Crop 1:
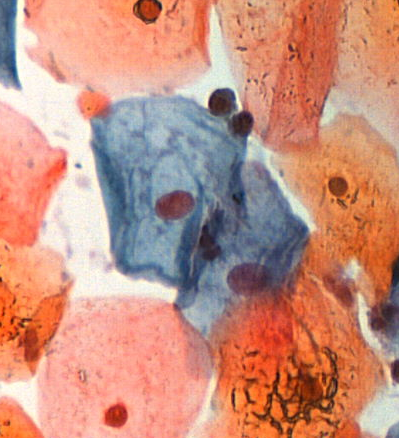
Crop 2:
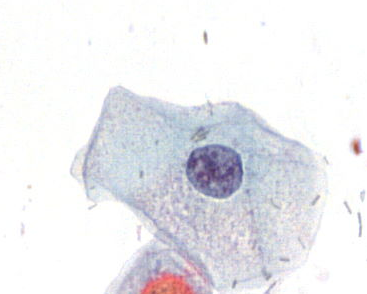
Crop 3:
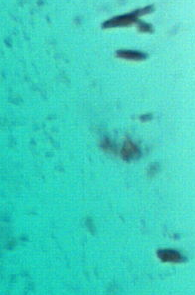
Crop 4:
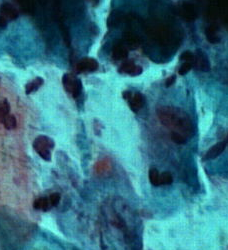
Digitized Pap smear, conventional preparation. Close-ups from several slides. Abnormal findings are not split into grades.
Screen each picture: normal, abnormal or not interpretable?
Crop 1: no epithelial abnormality (NILM)
Crop 2: abnormal epithelial cells
Crop 3: not suitable for evaluation
Crop 4: not suitable for evaluation